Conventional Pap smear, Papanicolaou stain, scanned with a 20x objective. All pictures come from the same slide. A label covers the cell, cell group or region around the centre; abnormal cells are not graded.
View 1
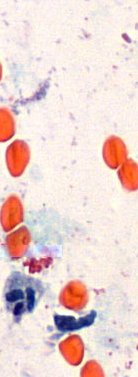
Interpretation: not suitable for evaluation.
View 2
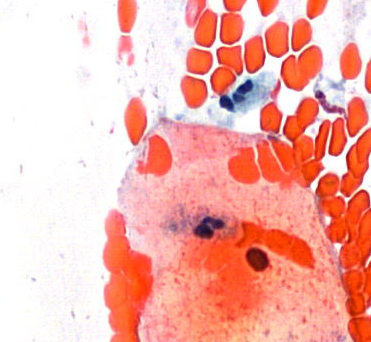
Normal cells (NILM).
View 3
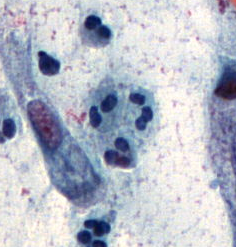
Normal cells (NILM).